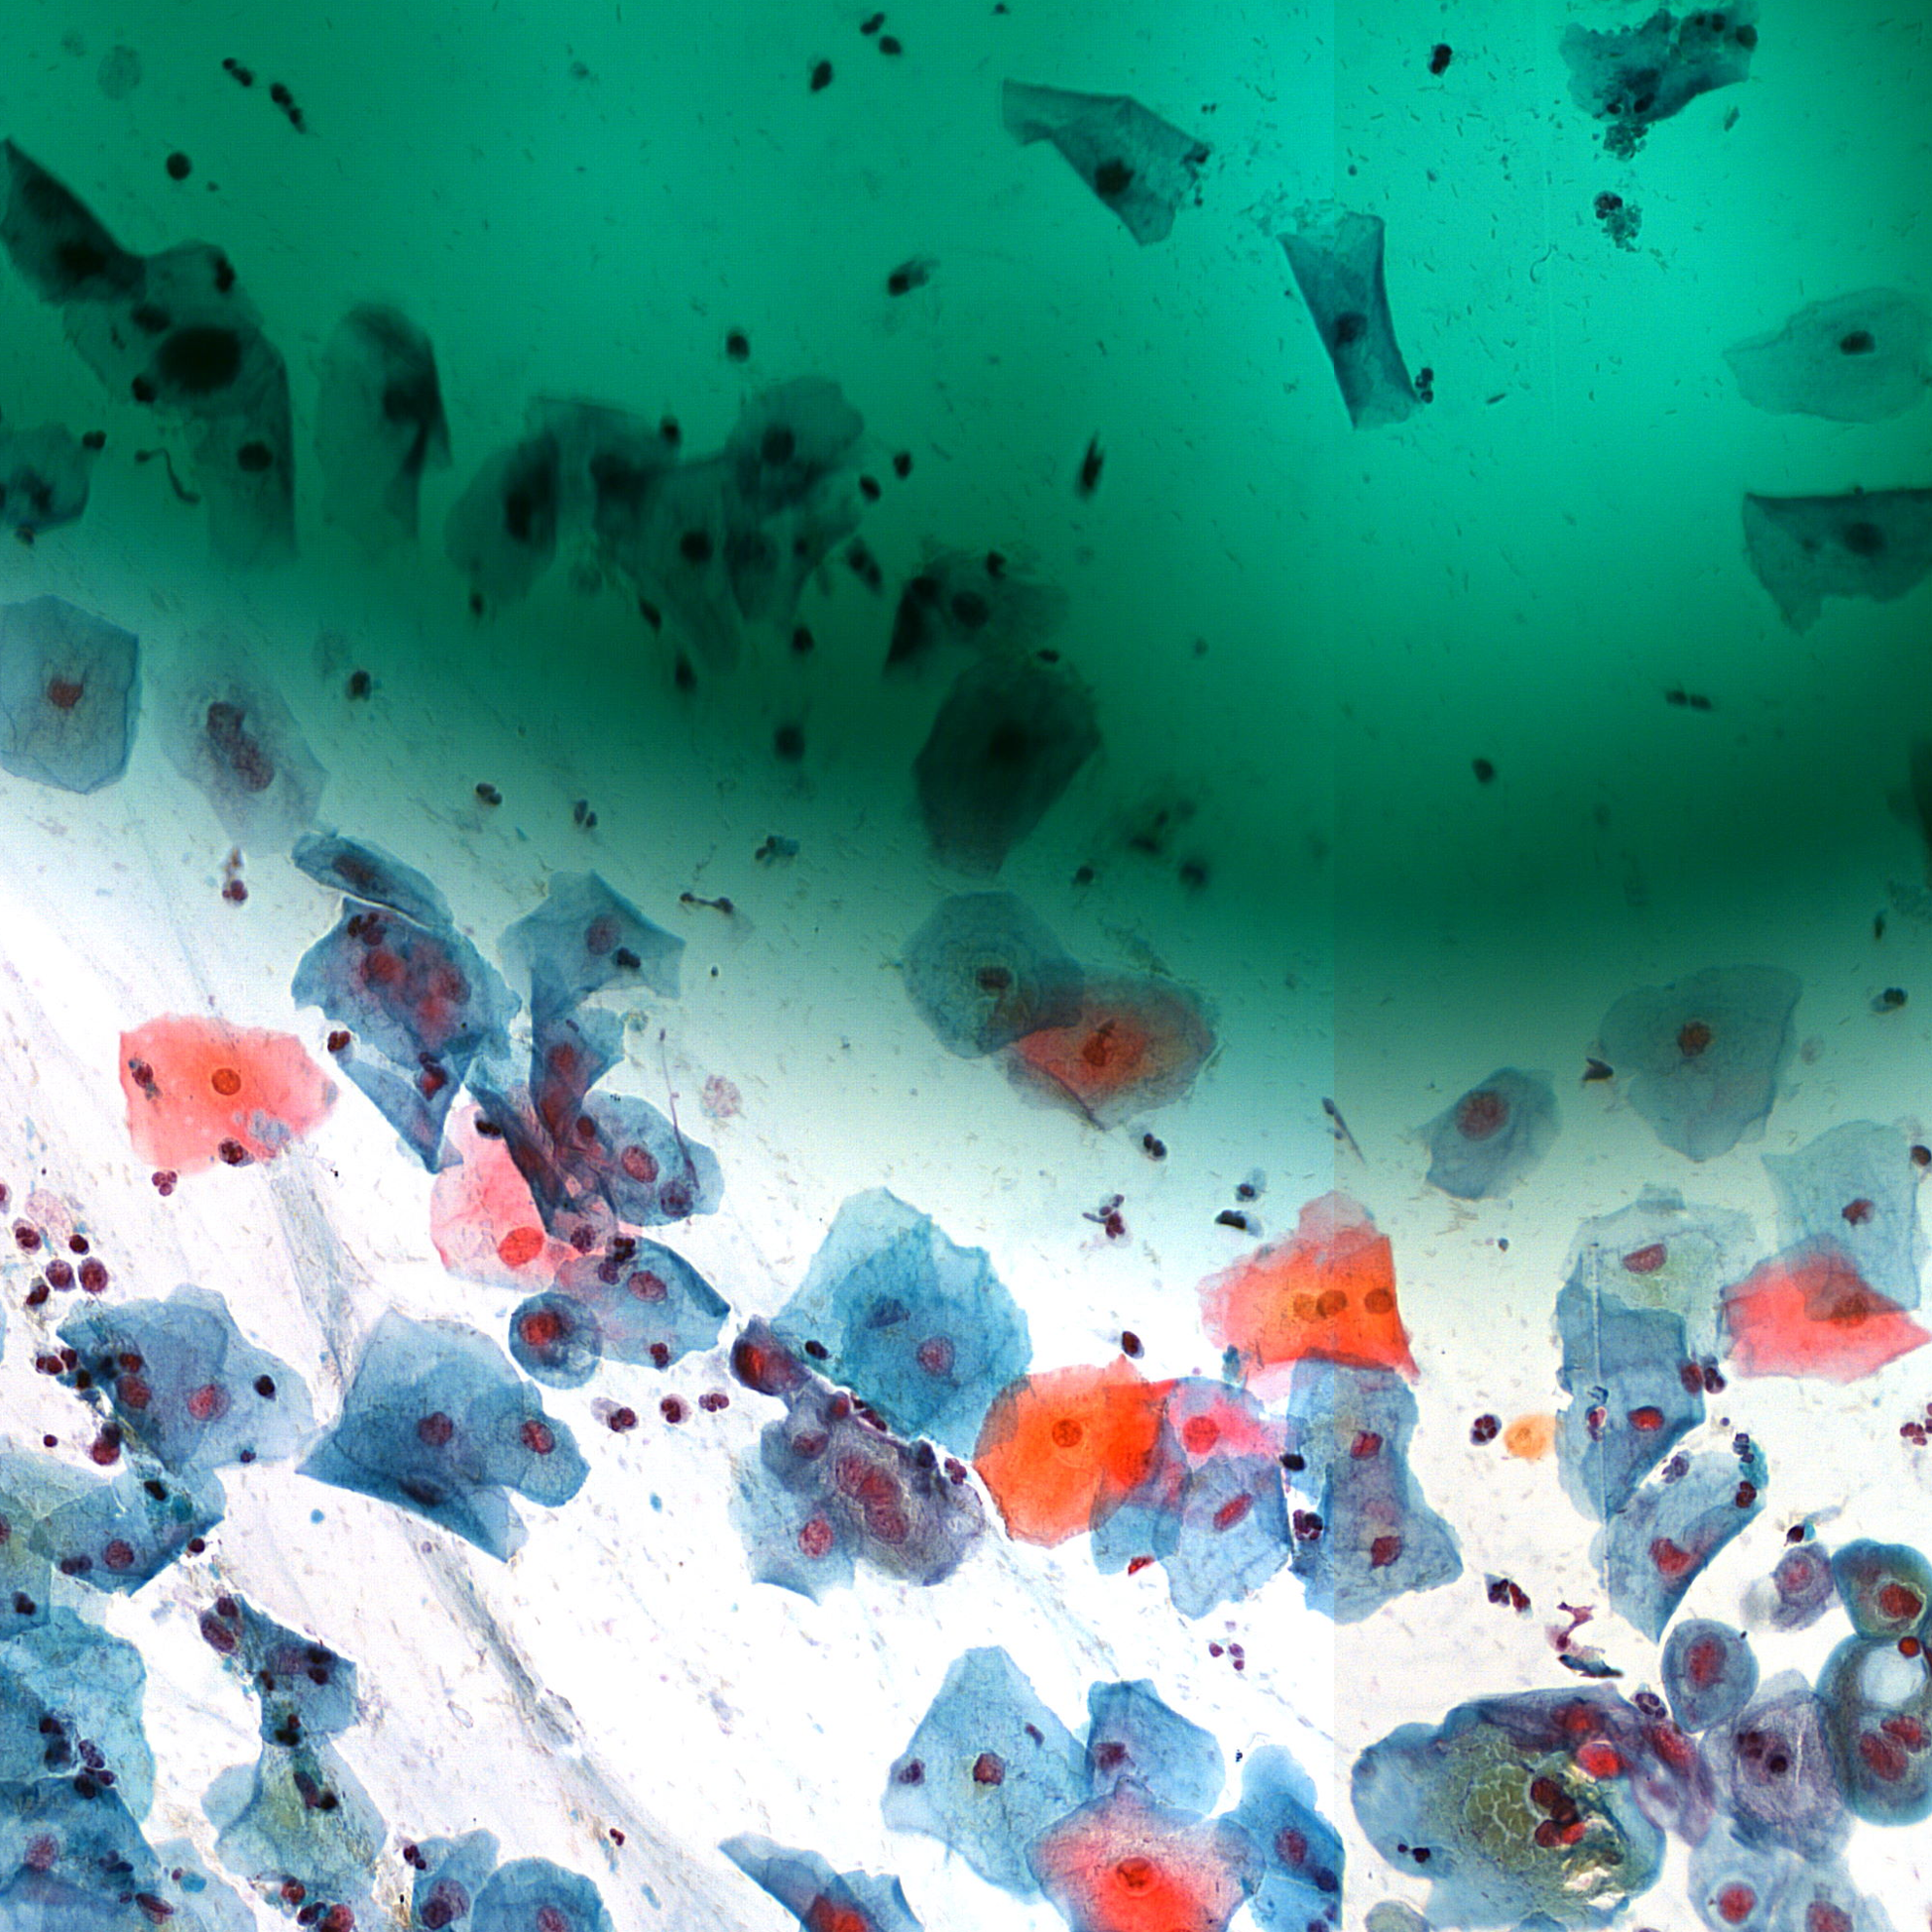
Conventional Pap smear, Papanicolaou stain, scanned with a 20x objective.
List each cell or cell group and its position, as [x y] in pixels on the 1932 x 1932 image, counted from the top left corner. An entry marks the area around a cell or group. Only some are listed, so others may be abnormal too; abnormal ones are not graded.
Epithelial cell abnormality: [846 1505]; [1859 1727]
Negative for intraepithelial lesion or malignancy (NILM): [960 985]; [1702 1059]; [222 1096]; [658 1302]; [1885 1560]; [79 1721]; [1055 1740]; [1280 1828]